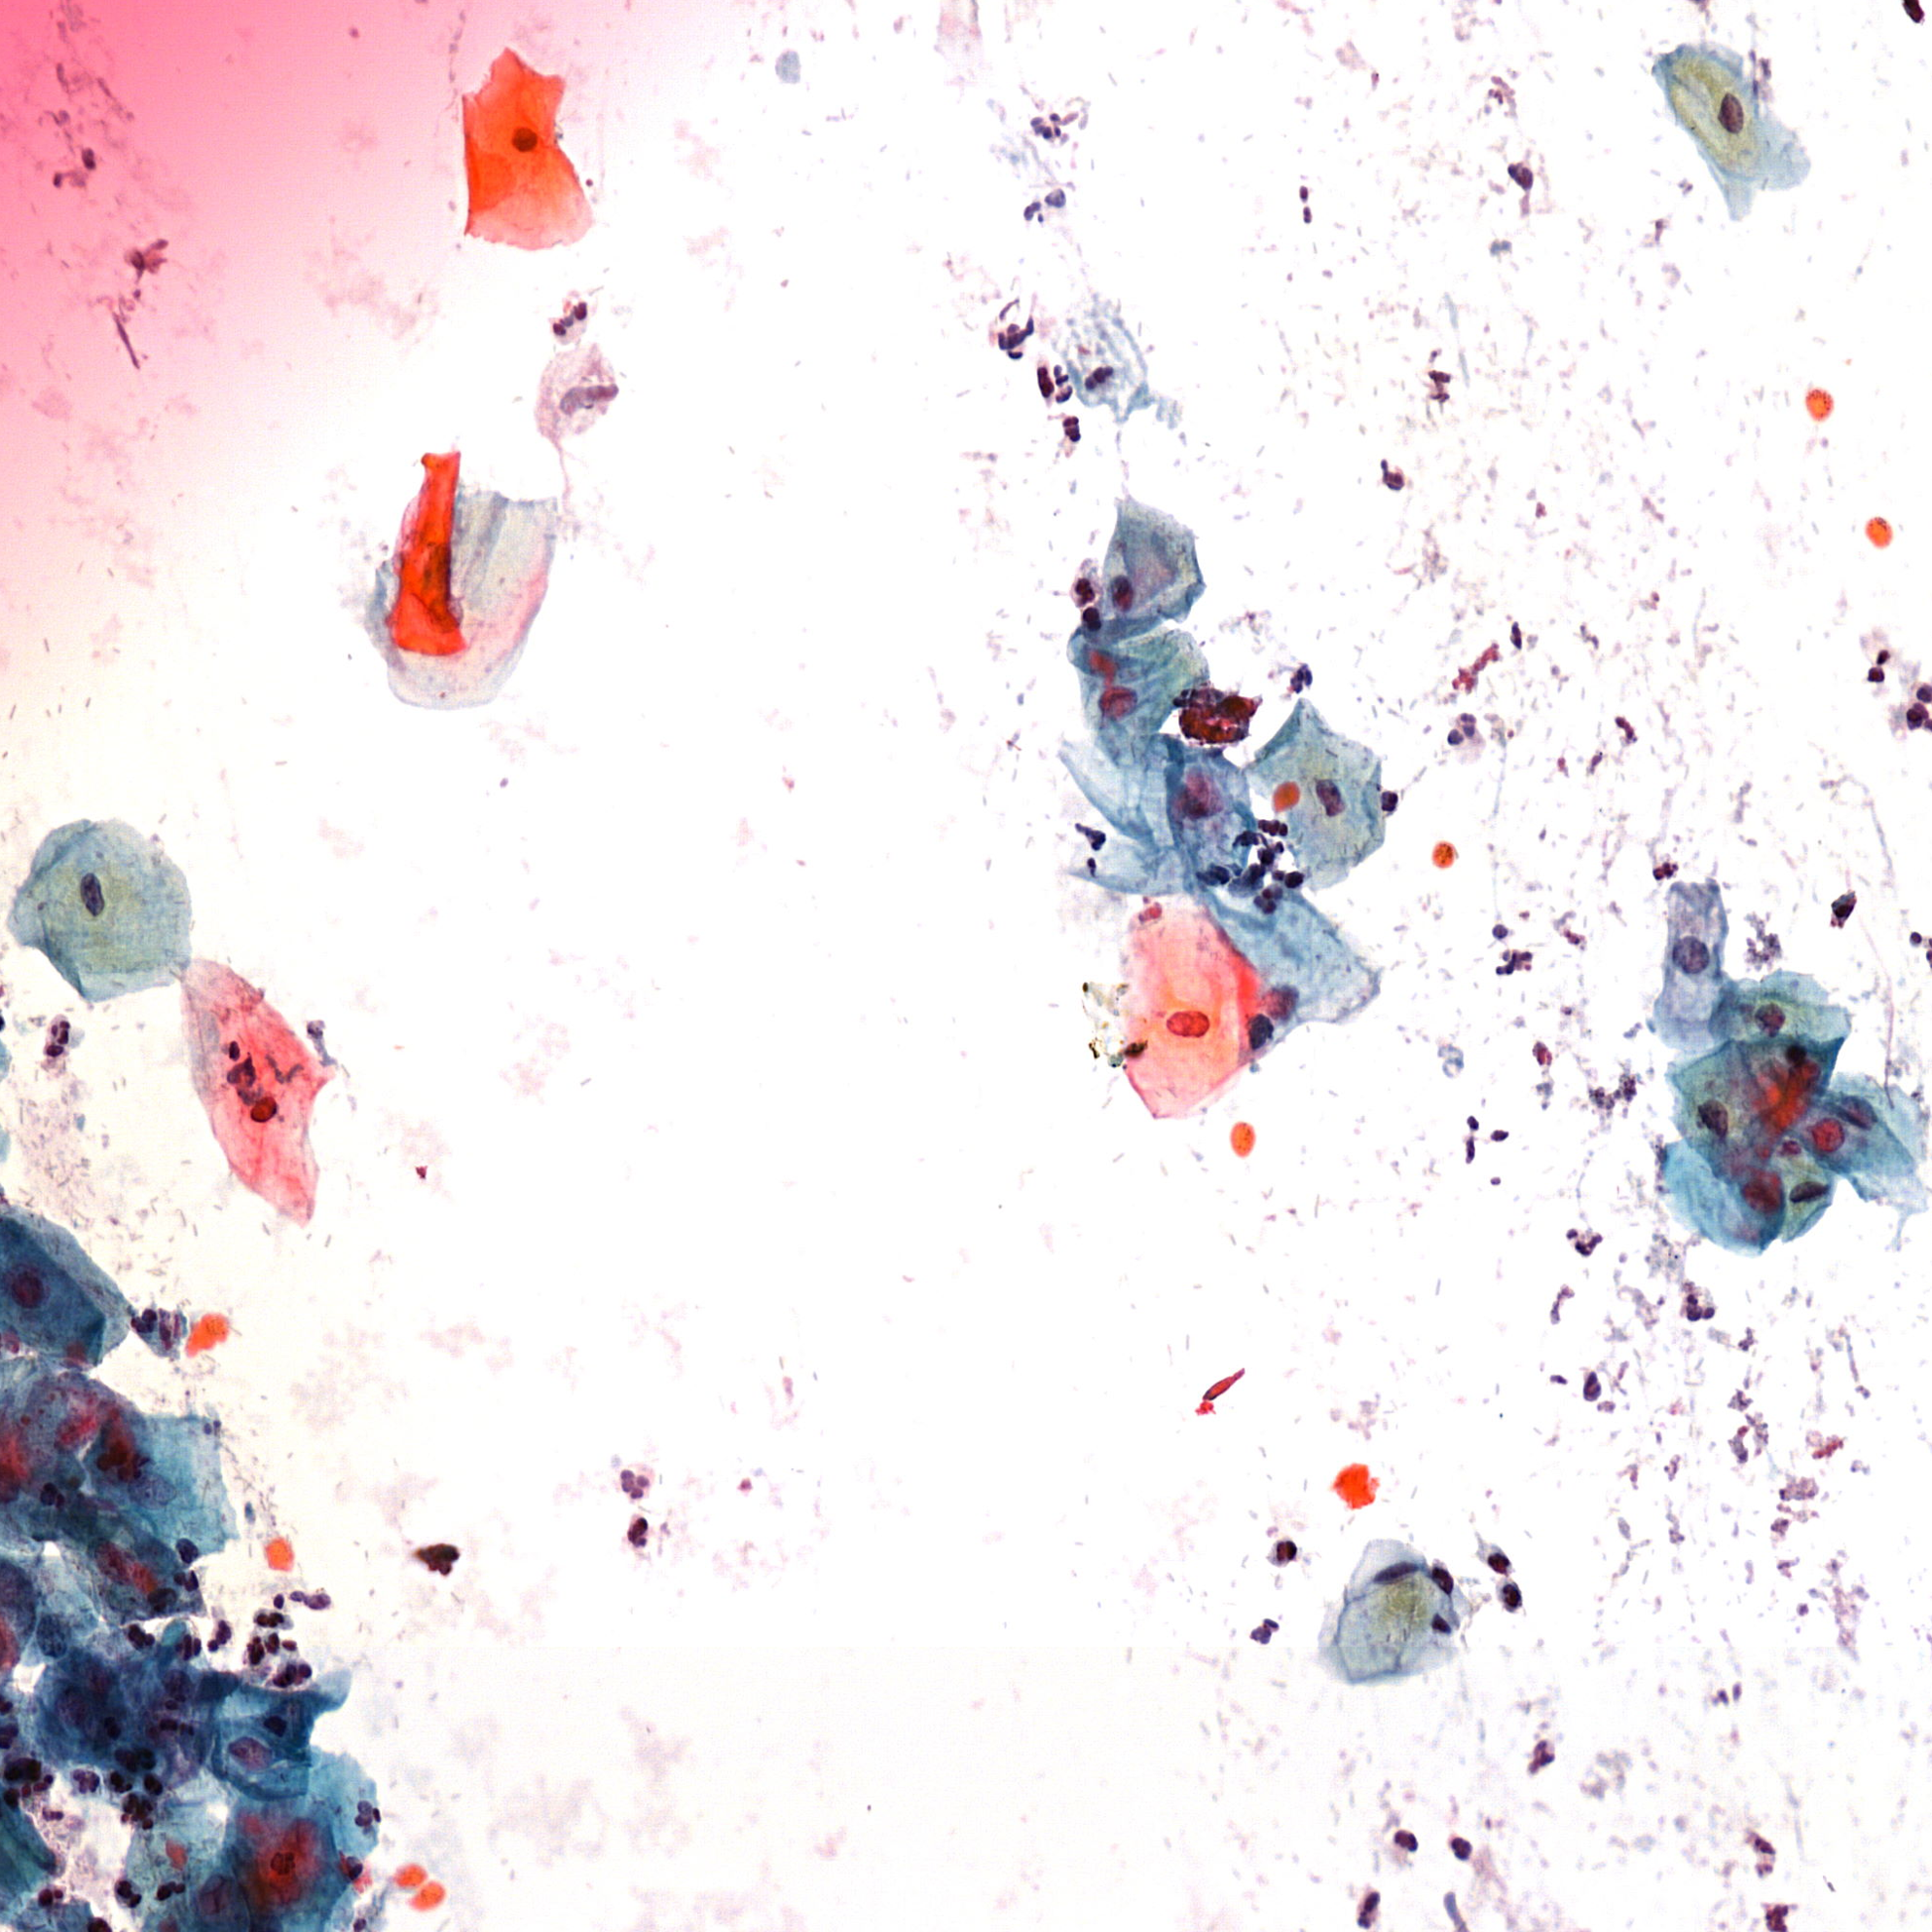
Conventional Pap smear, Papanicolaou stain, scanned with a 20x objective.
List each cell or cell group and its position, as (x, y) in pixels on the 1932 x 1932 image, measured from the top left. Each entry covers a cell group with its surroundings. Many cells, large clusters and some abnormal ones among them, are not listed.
Epithelial cell abnormality: (1751, 1096); (276, 1765)
Negative for intraepithelial lesion or malignancy (NILM): (1733, 120); (120, 908); (251, 1062)